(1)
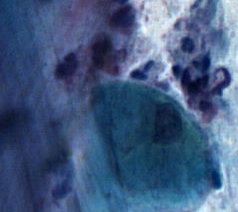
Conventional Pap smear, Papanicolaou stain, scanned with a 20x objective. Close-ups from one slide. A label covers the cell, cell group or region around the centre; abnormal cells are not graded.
Abnormal cells (epithelial cell abnormality).
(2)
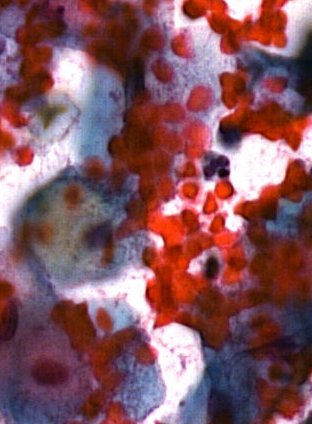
Classified as no epithelial abnormality (NILM).
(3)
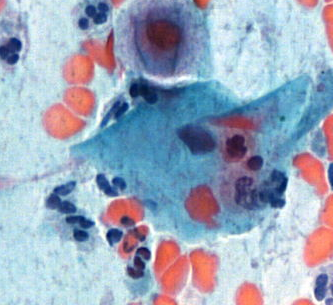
No epithelial abnormality (NILM).
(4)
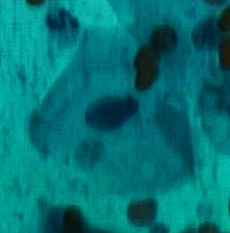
Interpretation: abnormal cells (epithelial cell abnormality).
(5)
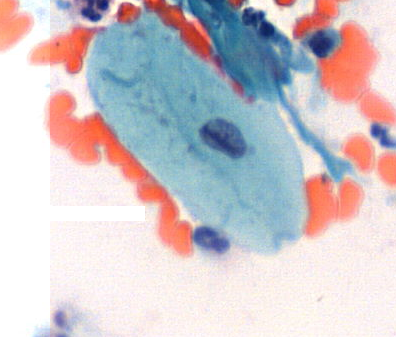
Classified as no epithelial abnormality (NILM).